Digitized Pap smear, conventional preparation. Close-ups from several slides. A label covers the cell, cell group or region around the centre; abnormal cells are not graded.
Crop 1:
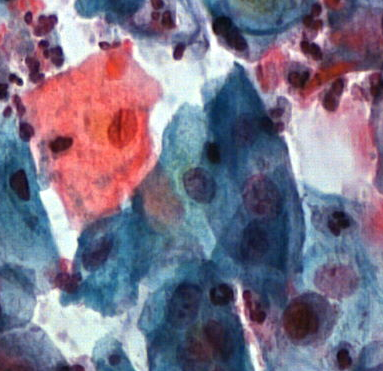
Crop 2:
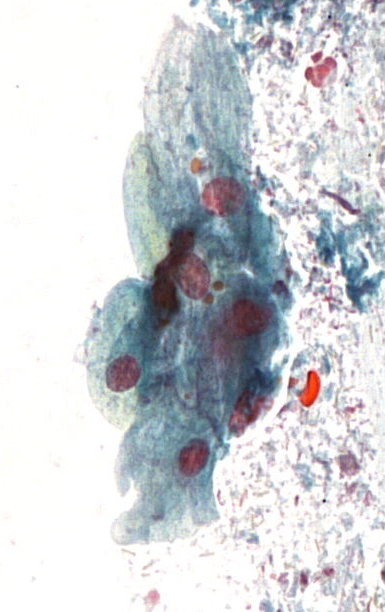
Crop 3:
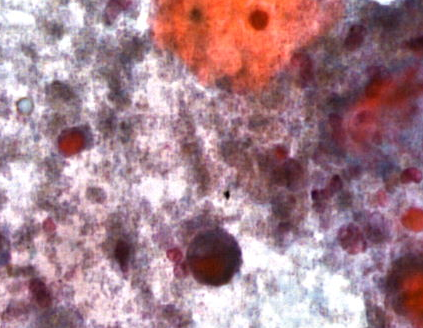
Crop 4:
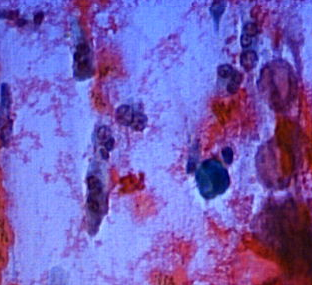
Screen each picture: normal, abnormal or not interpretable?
Crop 1: no epithelial abnormality (NILM)
Crop 2: no epithelial abnormality (NILM)
Crop 3: not interpretable
Crop 4: not interpretable